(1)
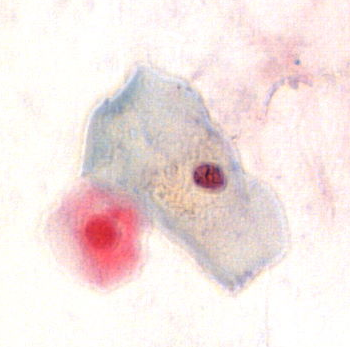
Cervical cytology (conventional smear), Papanicolaou stain.
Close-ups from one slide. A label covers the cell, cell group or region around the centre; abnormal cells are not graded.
{"screening_result": "normal cells (NILM)"}
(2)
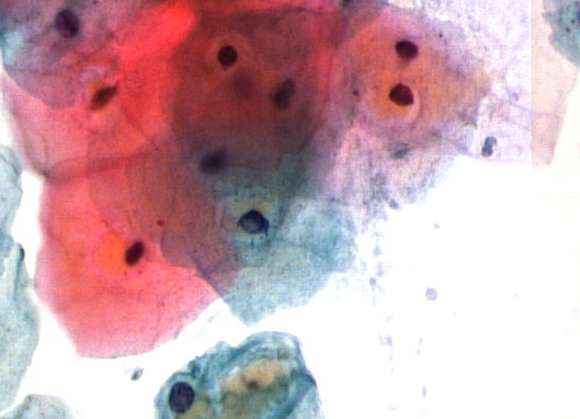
{"screening_result": "normal cells (NILM)"}
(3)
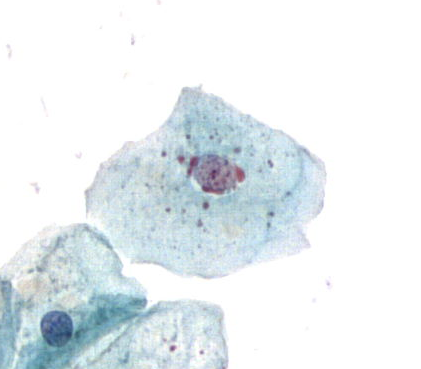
{"screening_result": "normal cells (NILM)"}
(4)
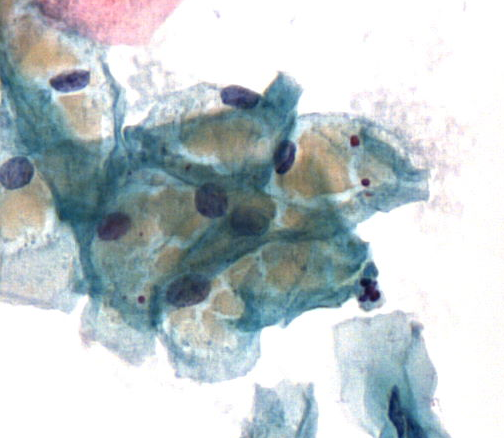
{"screening_result": "normal cells (NILM)"}
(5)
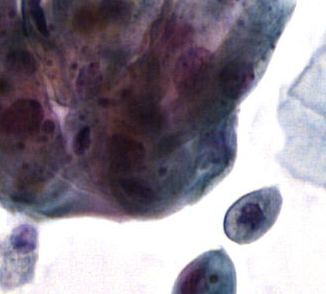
{"screening_result": "not interpretable"}
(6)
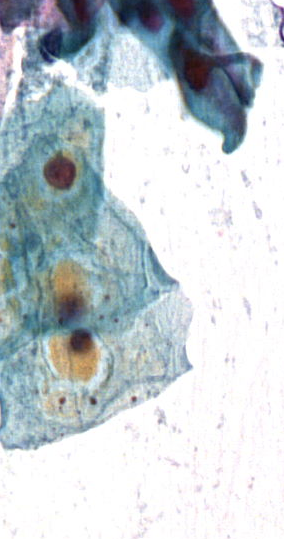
{"screening_result": "normal cells (NILM)"}
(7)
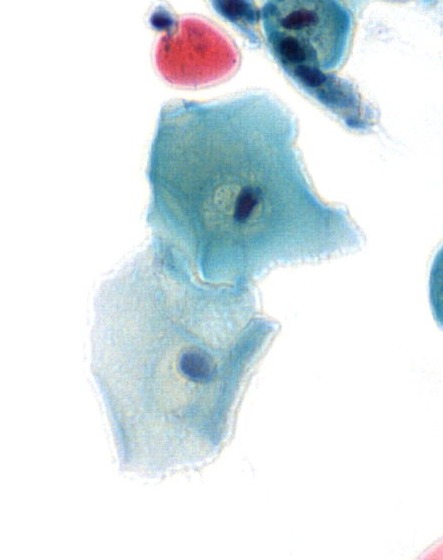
{"screening_result": "normal cells (NILM)"}
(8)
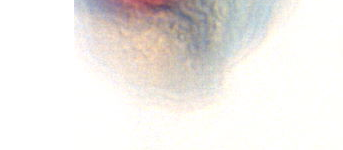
{"screening_result": "not interpretable"}